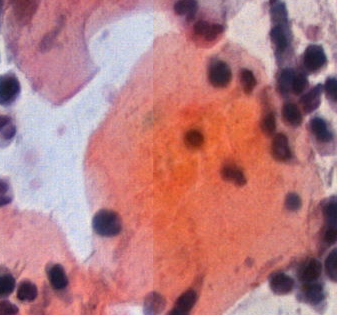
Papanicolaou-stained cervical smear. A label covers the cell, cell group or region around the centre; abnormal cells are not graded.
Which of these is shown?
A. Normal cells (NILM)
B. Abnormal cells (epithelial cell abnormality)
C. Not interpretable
A. Normal cells (NILM)